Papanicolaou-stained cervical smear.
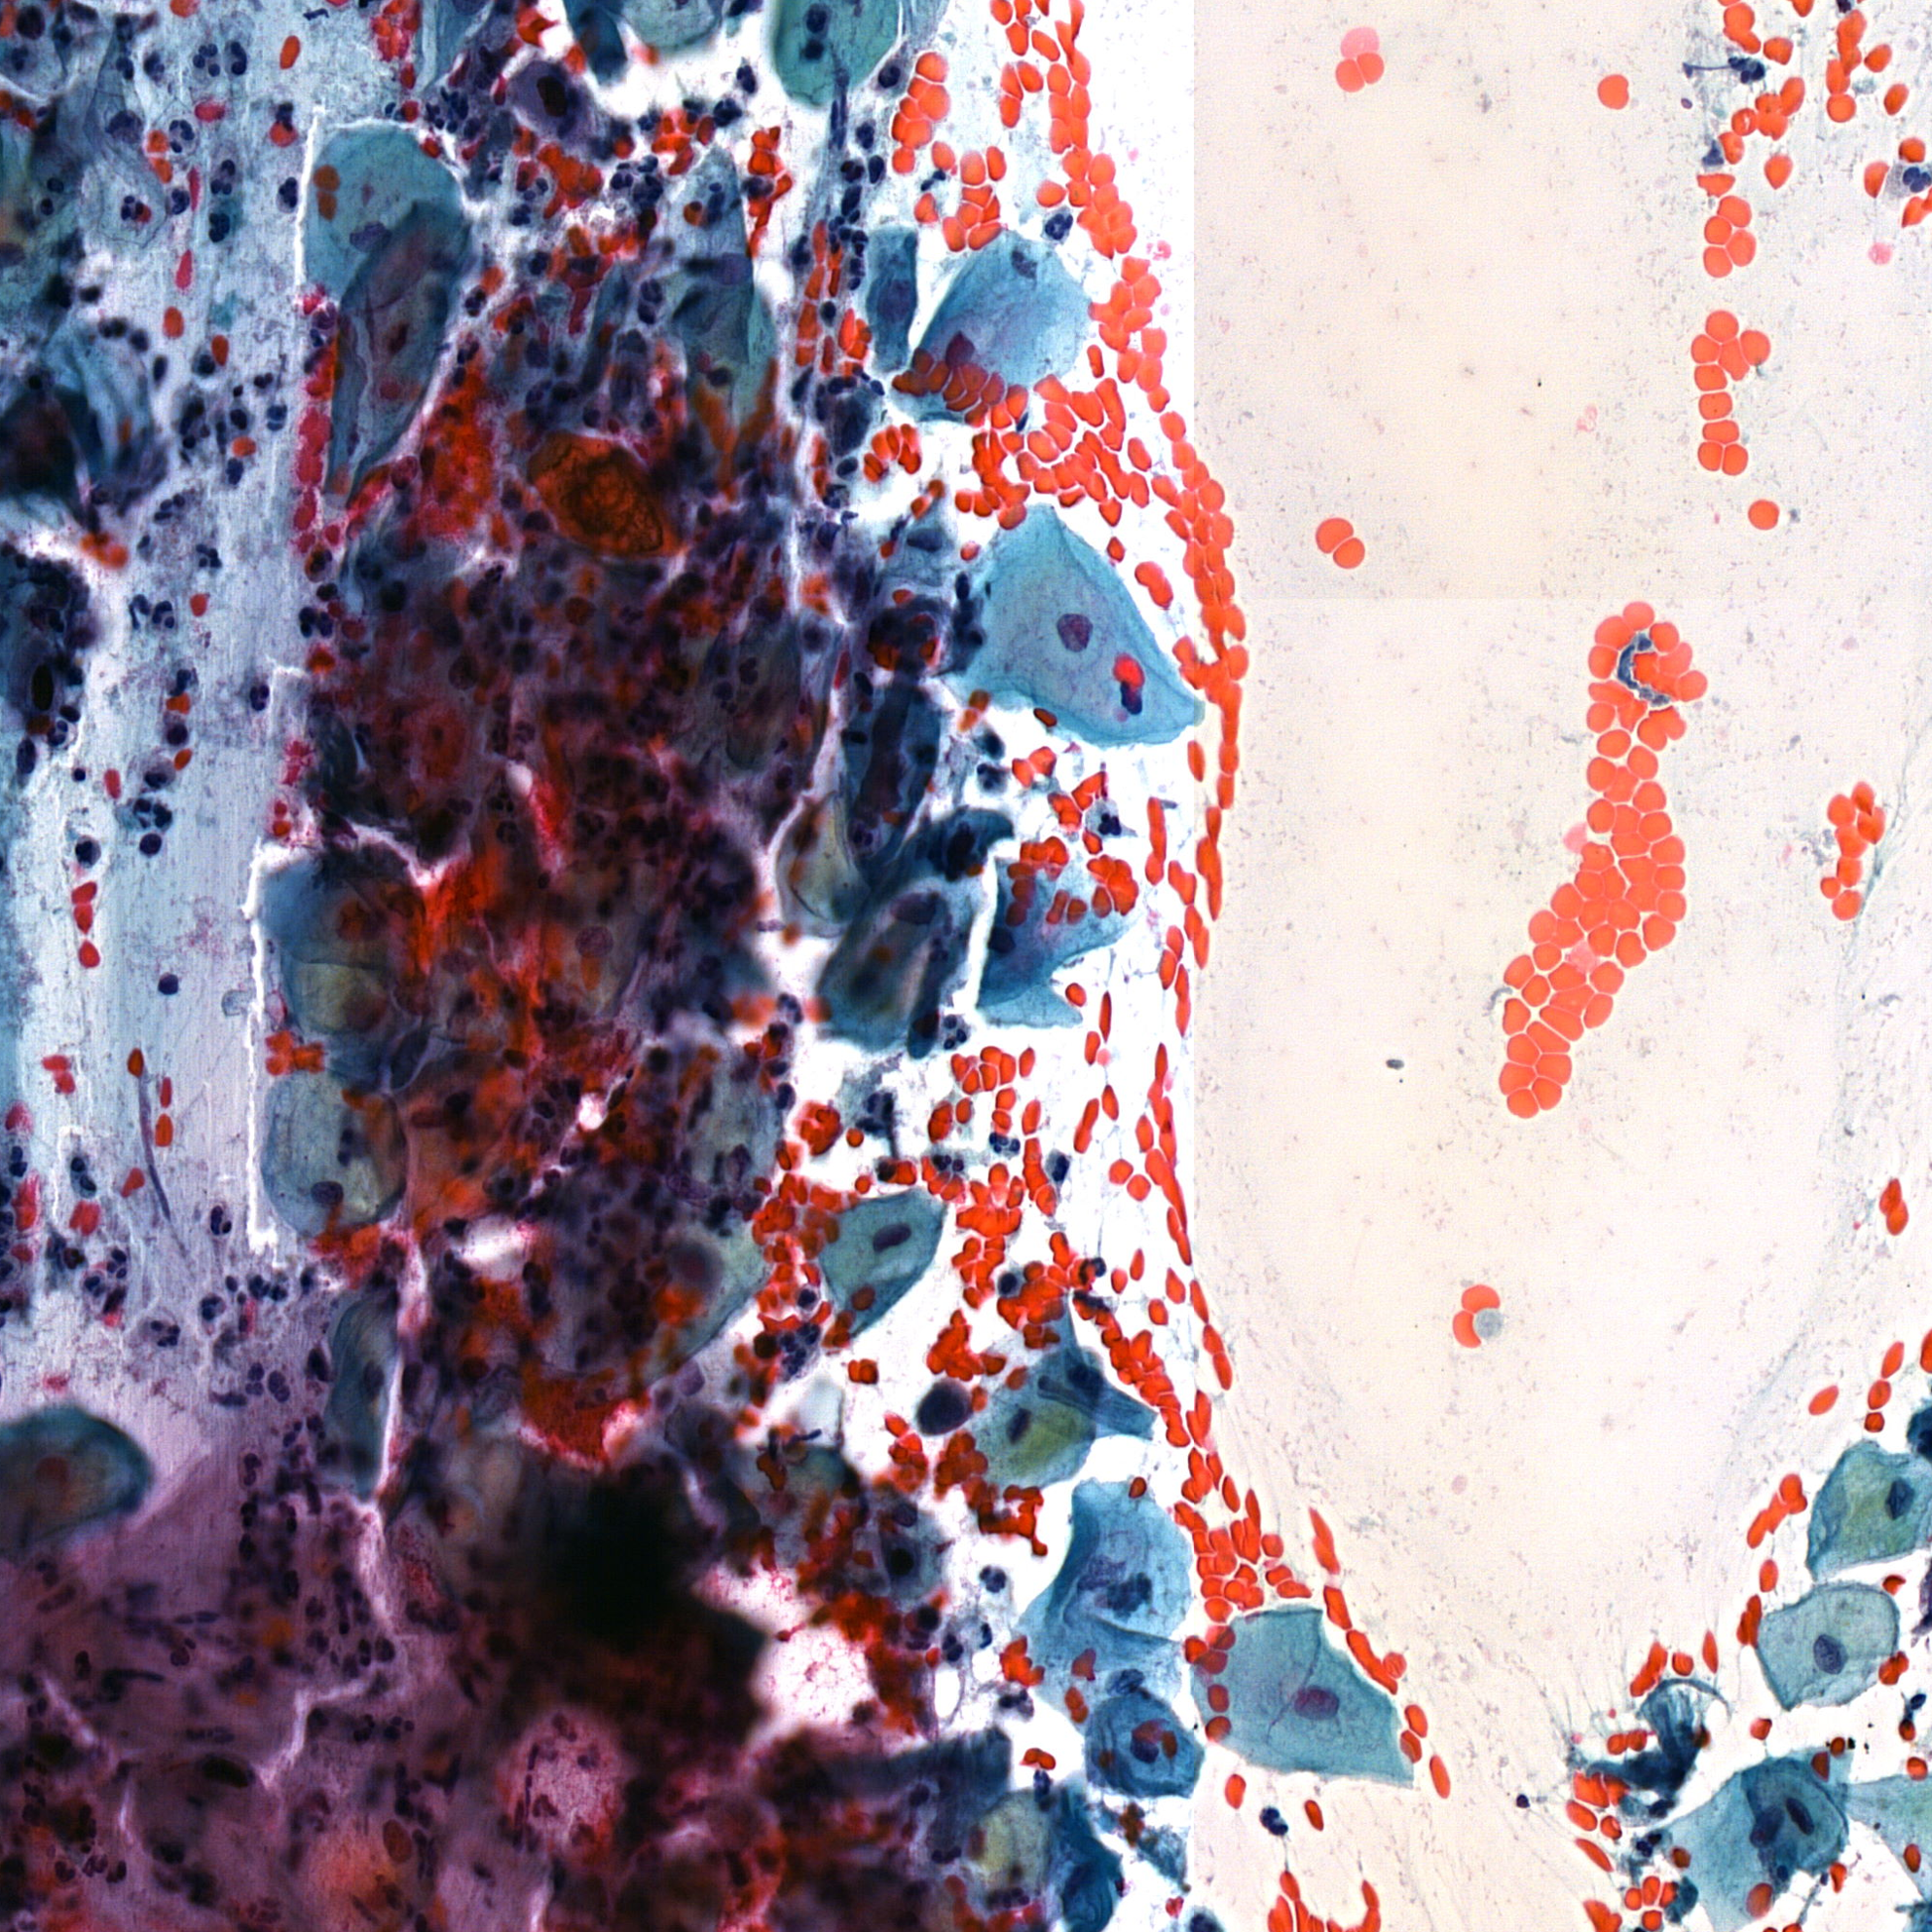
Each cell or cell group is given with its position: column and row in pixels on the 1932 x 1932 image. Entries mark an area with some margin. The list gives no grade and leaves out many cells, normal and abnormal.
- column 848, row 50: normal cells (NILM)
- column 1024, row 624: normal cells (NILM)
- column 1030, row 954: normal cells (NILM)
- column 317, row 1153: normal cells (NILM)
- column 1050, row 1867: normal cells (NILM)